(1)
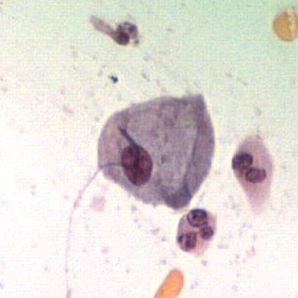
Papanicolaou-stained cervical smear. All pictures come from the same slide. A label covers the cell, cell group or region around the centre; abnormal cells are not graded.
No epithelial abnormality (NILM).
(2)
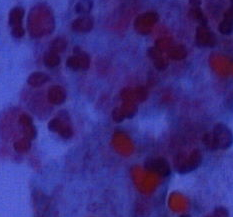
Read as not suitable for evaluation.
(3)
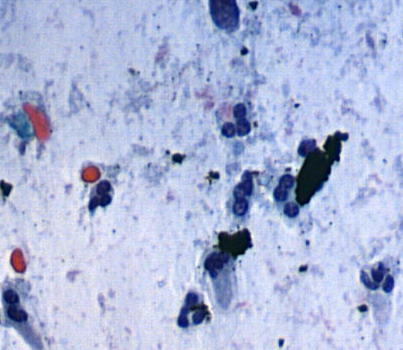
Read as not suitable for evaluation.
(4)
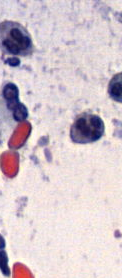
Seen here: not suitable for evaluation.
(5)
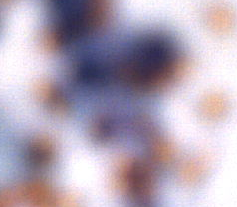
Classified as not suitable for evaluation.
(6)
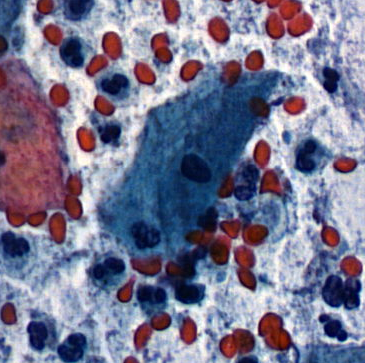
Seen here: no epithelial abnormality (NILM).
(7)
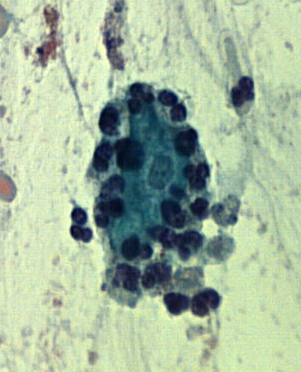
Seen here: not suitable for evaluation.
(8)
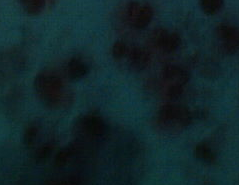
Not suitable for evaluation.